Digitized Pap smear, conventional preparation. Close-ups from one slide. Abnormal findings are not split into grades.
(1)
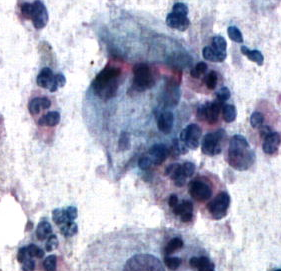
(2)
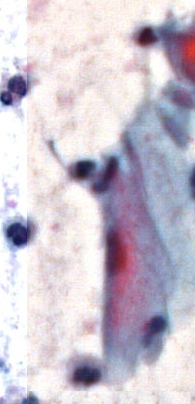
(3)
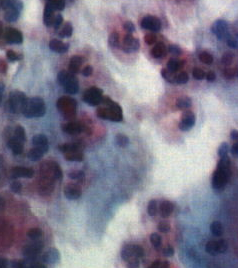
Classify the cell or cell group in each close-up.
Image 1: not suitable for evaluation
Image 2: not suitable for evaluation
Image 3: not suitable for evaluation